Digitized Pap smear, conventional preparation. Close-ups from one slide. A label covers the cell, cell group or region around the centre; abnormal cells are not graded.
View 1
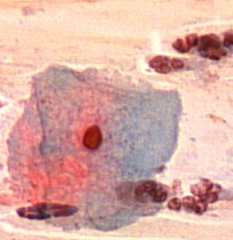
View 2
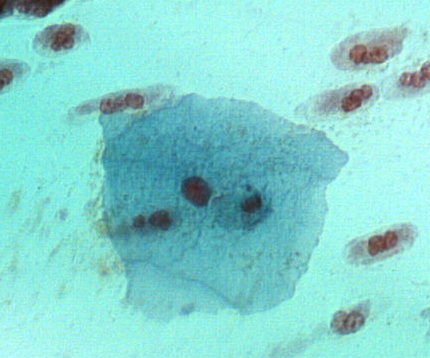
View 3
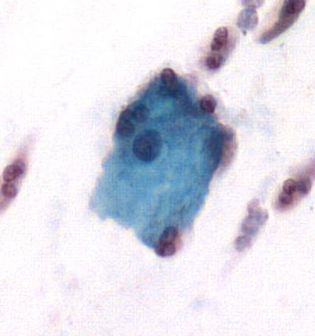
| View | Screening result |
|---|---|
| 1 | normal cells (NILM) |
| 2 | normal cells (NILM) |
| 3 | normal cells (NILM) |